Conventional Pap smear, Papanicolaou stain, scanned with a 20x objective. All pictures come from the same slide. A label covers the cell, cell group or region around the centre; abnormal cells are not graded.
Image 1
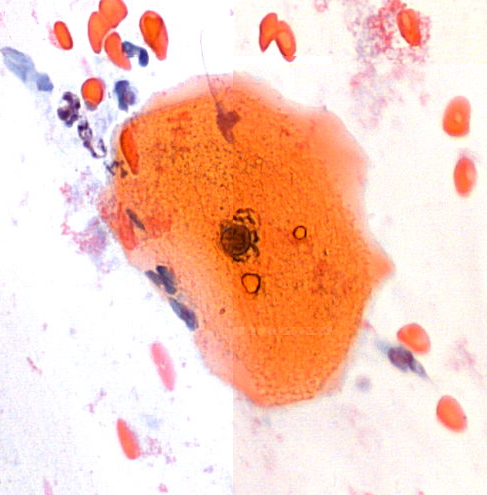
{"screening_result": "normal cells (NILM)"}
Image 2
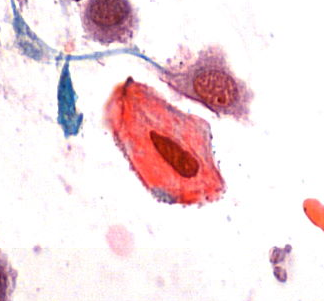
{"screening_result": "abnormal cells (epithelial cell abnormality)"}
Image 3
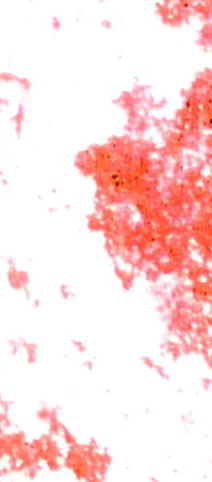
{"screening_result": "not interpretable"}
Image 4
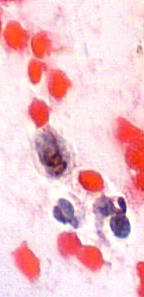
{"screening_result": "not interpretable"}
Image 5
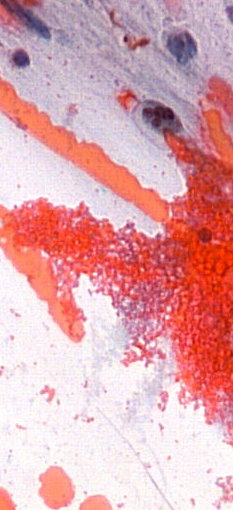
{"screening_result": "not interpretable"}